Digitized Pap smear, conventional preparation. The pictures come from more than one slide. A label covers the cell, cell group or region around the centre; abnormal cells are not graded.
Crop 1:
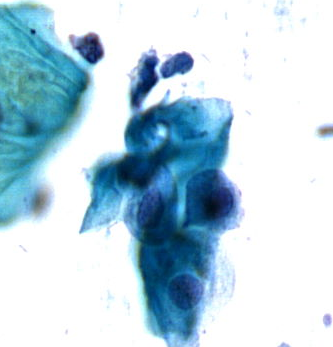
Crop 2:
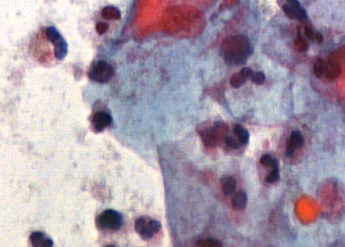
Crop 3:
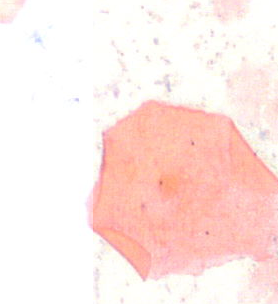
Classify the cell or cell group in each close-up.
Crop 1: abnormal epithelial cells
Crop 2: unsuitable for assessment
Crop 3: unsuitable for assessment